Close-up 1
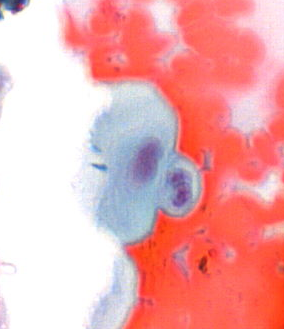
Conventional Pap smear, Papanicolaou stain, scanned with a 20x objective.
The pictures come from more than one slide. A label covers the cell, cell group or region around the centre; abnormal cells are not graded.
Unsuitable for assessment.
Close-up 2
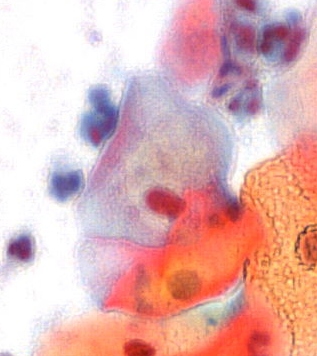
Interpretation: unsuitable for assessment.
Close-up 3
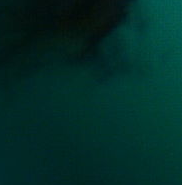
Classified as unsuitable for assessment.